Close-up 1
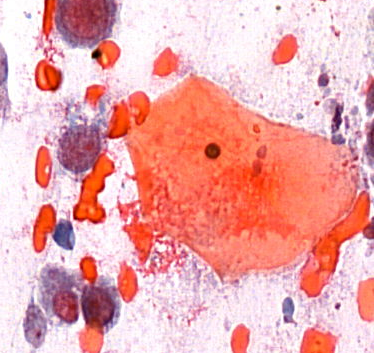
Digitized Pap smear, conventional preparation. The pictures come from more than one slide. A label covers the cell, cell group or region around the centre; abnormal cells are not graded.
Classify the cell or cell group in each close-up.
Read as negative for intraepithelial lesion or malignancy (NILM).
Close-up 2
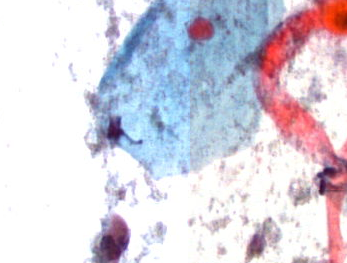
Read as not interpretable.
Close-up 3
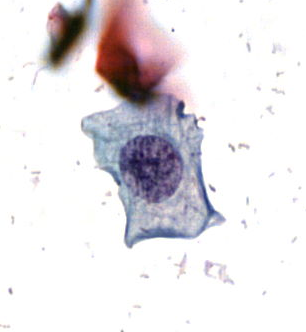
Read as epithelial cell abnormality.
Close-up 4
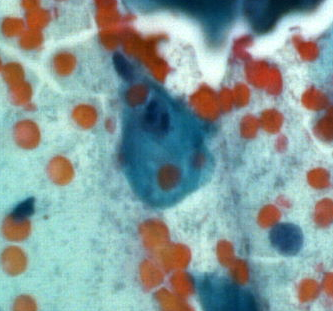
Interpretation: negative for intraepithelial lesion or malignancy (NILM).
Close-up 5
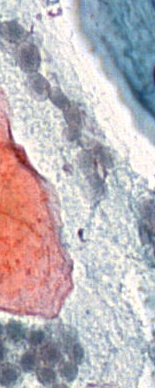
Not interpretable.